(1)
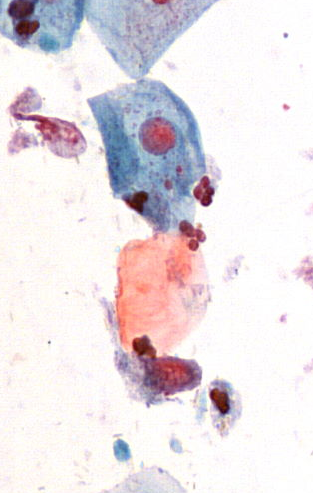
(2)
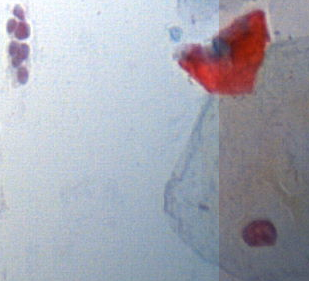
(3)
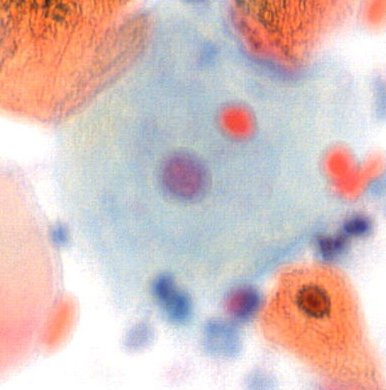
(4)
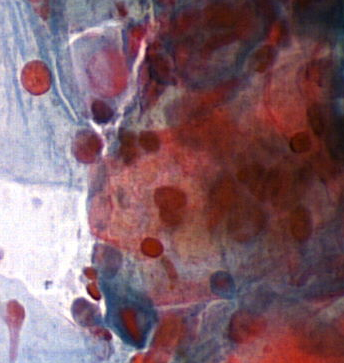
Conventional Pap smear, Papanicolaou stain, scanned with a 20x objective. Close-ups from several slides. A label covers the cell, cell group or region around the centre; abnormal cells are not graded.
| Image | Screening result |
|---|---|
| 1 | normal, NILM |
| 2 | unsuitable for assessment |
| 3 | unsuitable for assessment |
| 4 | normal, NILM |